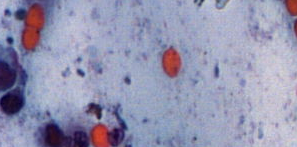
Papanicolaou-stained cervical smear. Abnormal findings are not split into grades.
Screening result: not suitable for evaluation